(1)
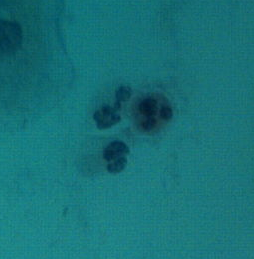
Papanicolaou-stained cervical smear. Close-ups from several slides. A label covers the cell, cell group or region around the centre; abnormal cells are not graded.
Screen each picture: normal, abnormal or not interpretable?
Read as not interpretable.
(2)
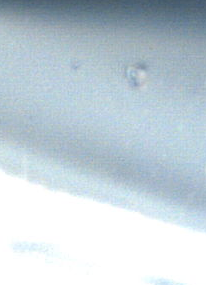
Classified as not interpretable.
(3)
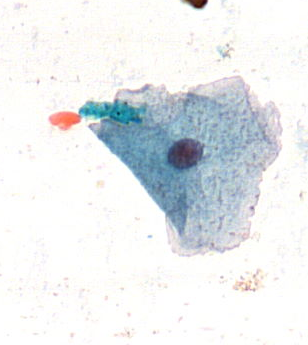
Interpretation: normal, NILM.
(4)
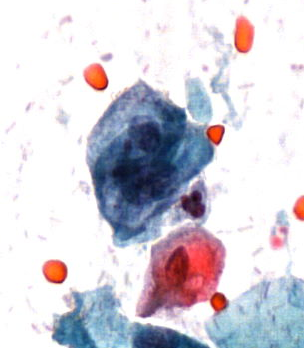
Seen here: epithelial cell abnormality.